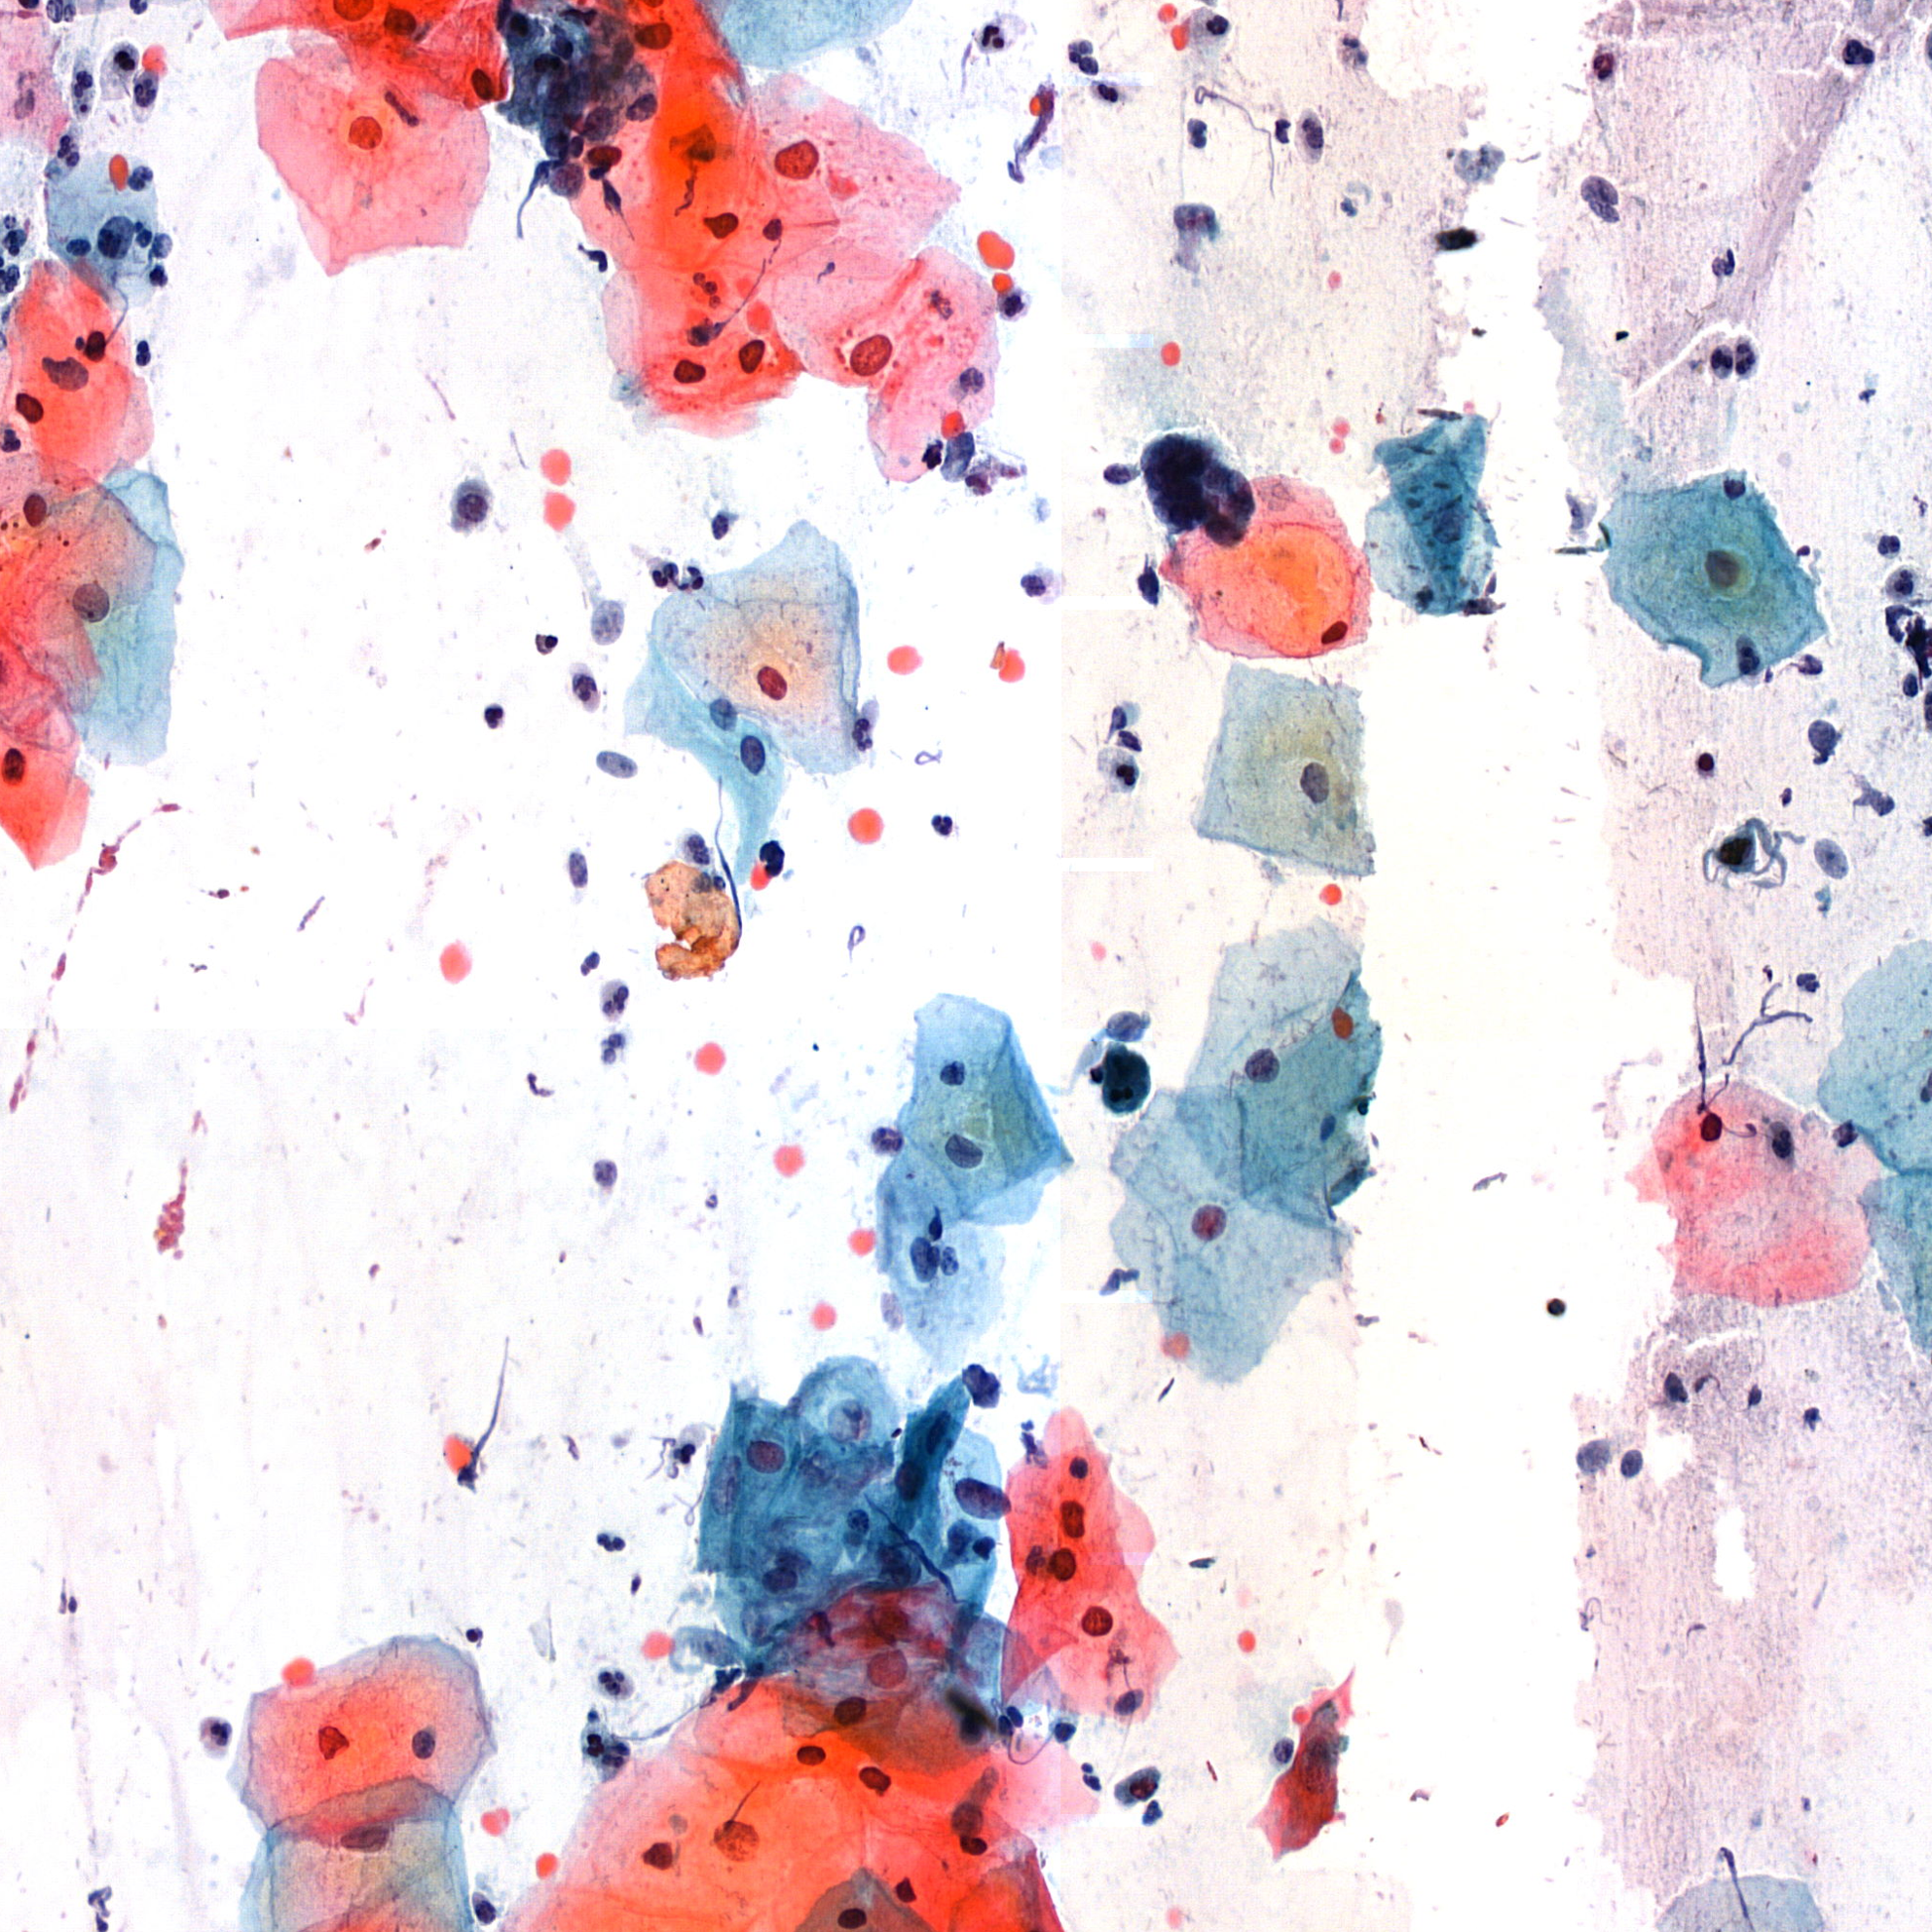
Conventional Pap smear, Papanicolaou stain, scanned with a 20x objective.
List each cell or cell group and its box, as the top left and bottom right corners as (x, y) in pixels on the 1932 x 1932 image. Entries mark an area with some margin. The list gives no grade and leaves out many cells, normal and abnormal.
1. Normal cells (NILM): (168, 0), (582, 345)
2. Normal cells (NILM): (1729, 855), (1932, 1418)
3. Normal cells (NILM): (1025, 830), (1474, 1468)
4. Normal cells (NILM): (1564, 995), (1932, 1392)